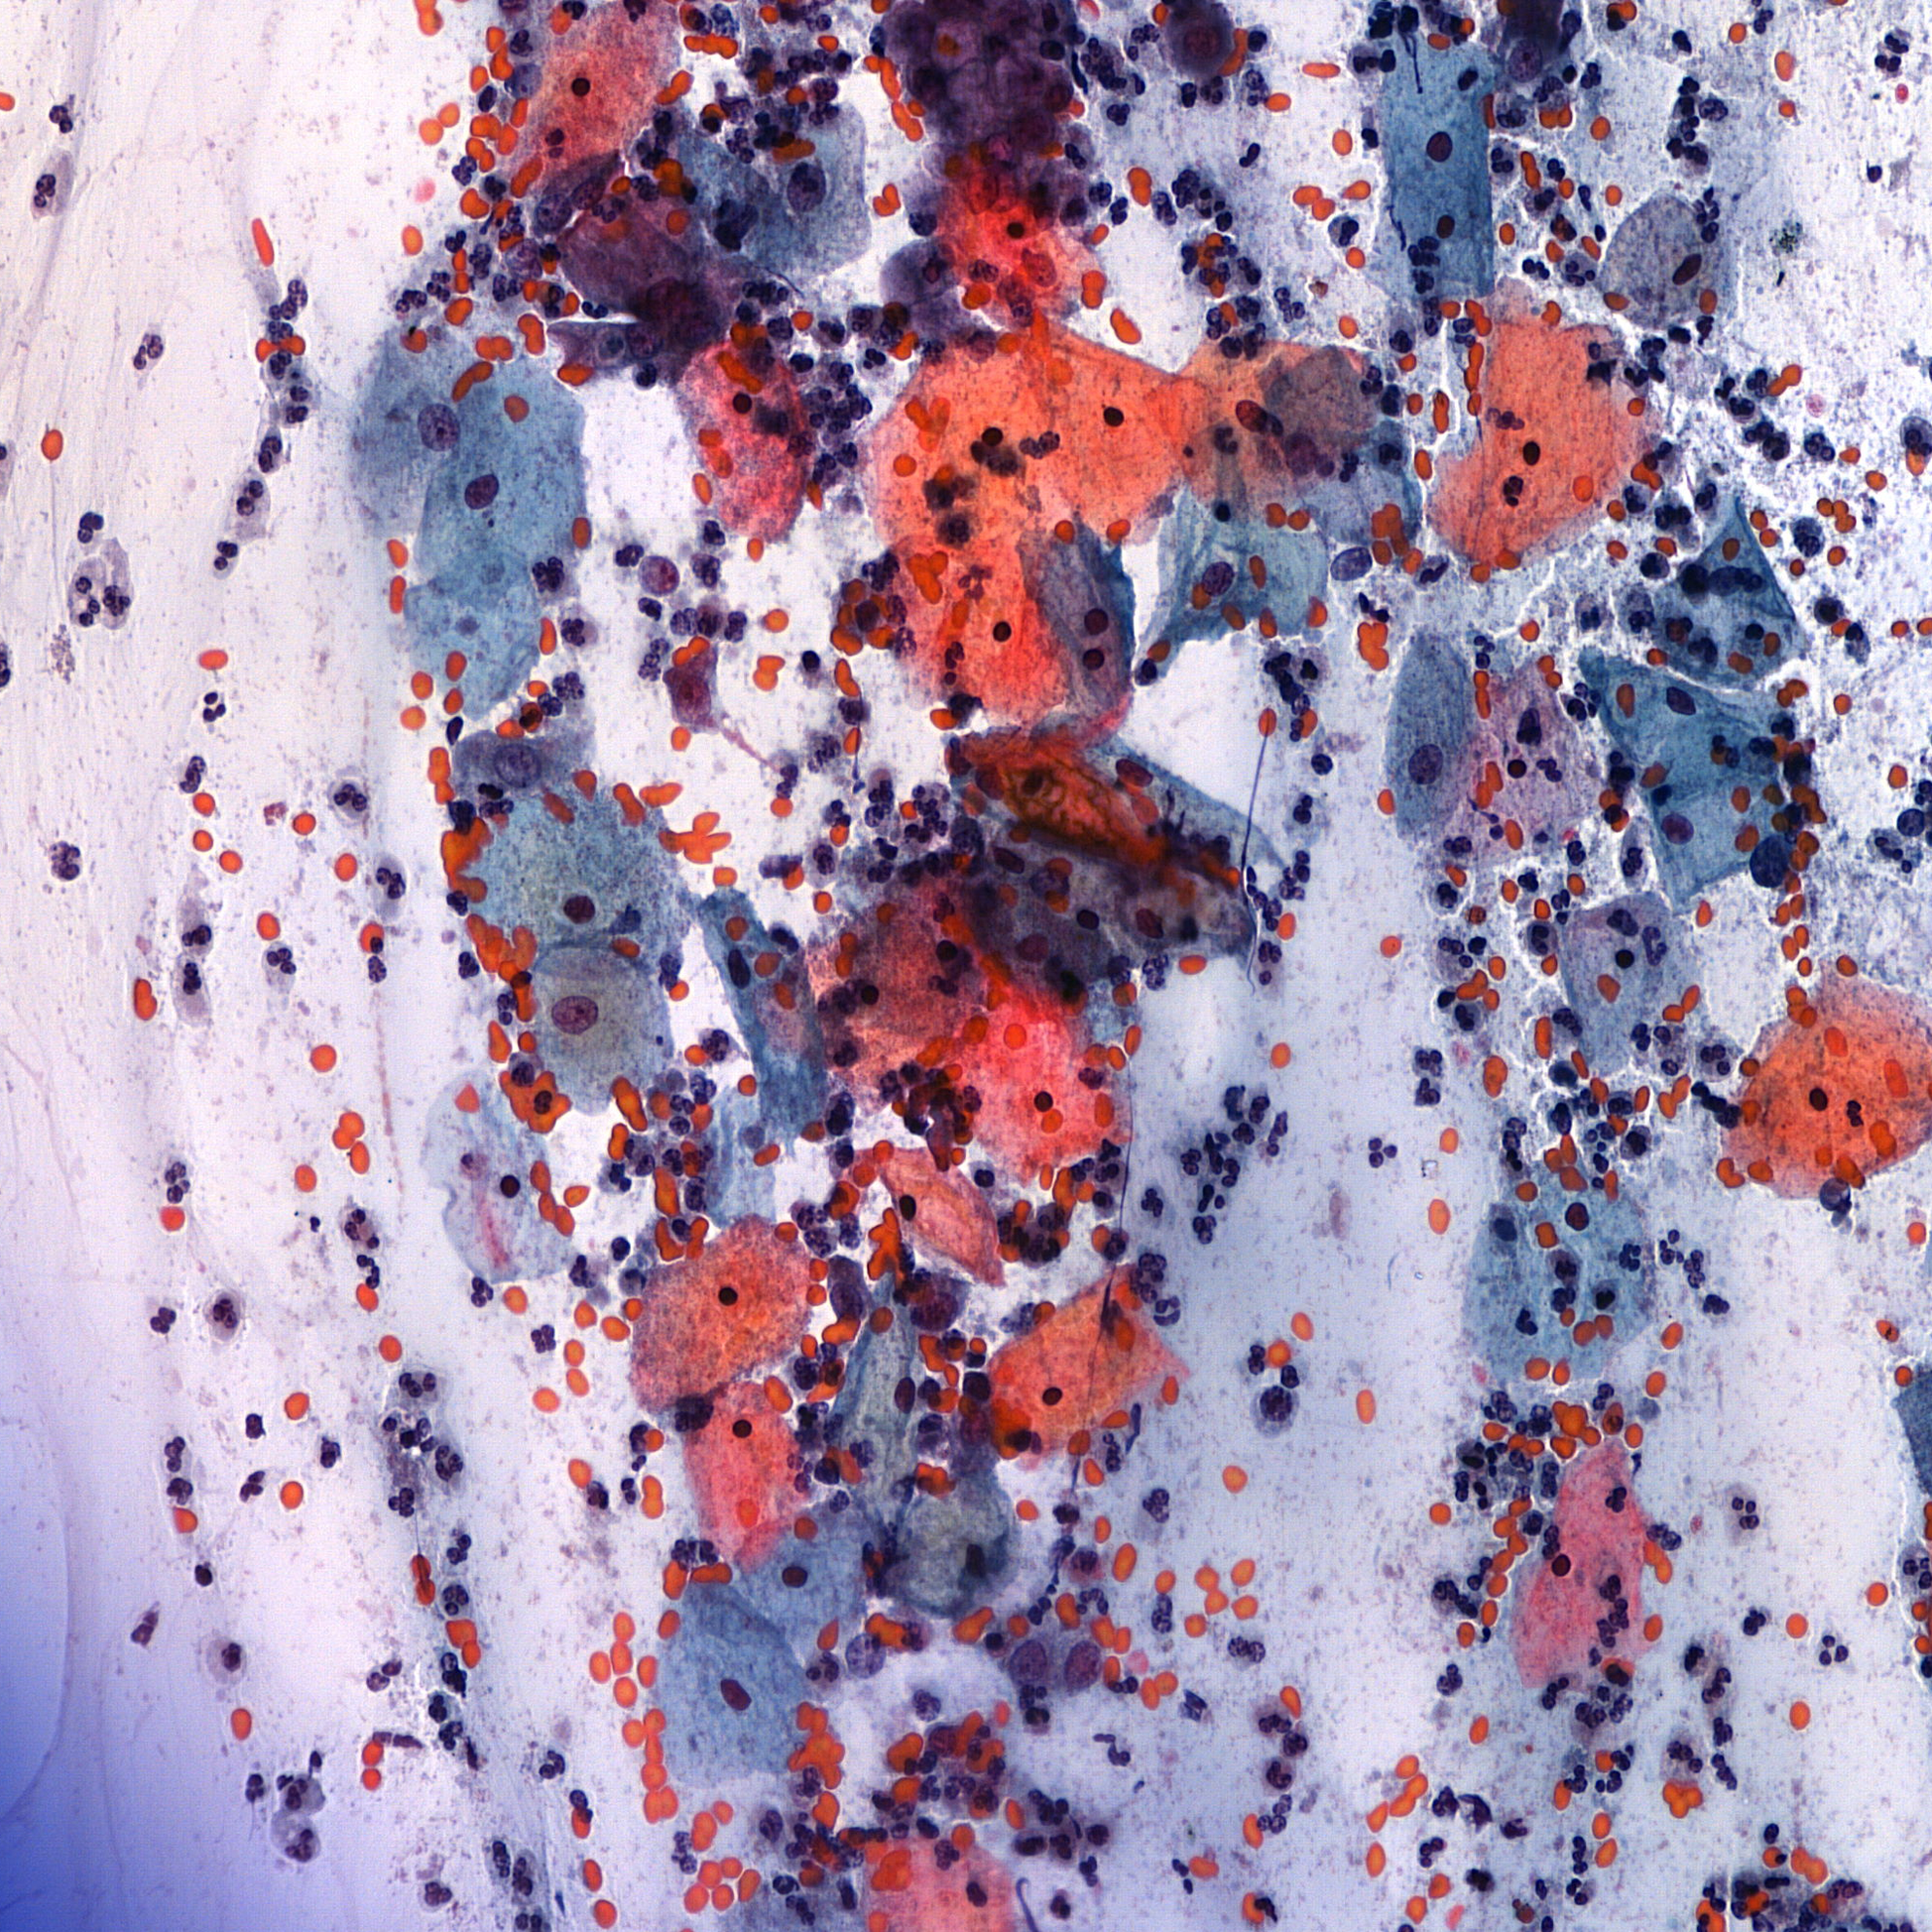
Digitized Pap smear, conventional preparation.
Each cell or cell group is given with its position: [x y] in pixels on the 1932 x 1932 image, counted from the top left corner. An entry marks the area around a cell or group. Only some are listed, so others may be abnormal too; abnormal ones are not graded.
Epithelial cell abnormality: [796 204]
Normal cells (NILM): [463 516]; [1435 731]; [1789 1097]; [924 1172]; [1078 1382]
Unsuitable for assessment: [726 17]; [926 19]; [1557 1266]; [1026 1641]; [1663 1672]; [206 1720]